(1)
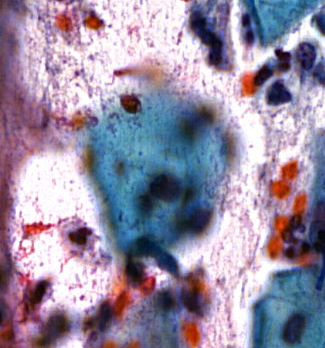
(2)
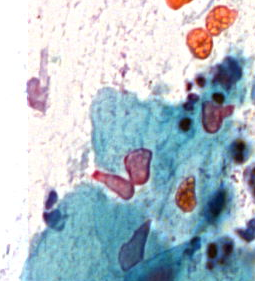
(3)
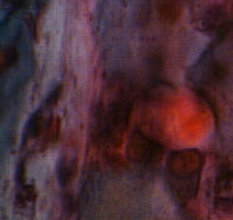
Digitized Pap smear, conventional preparation.
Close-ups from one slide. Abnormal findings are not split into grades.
Image 1: unsuitable for assessment
Image 2: unsuitable for assessment
Image 3: unsuitable for assessment